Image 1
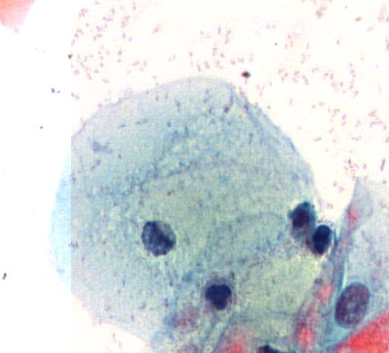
Papanicolaou-stained cervical smear.
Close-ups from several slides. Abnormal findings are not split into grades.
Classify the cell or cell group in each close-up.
Seen here: no epithelial abnormality (NILM).
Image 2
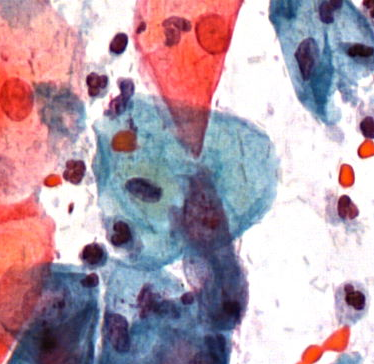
Read as no epithelial abnormality (NILM).
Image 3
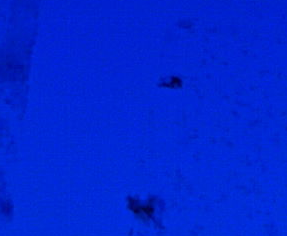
Unsuitable for assessment.
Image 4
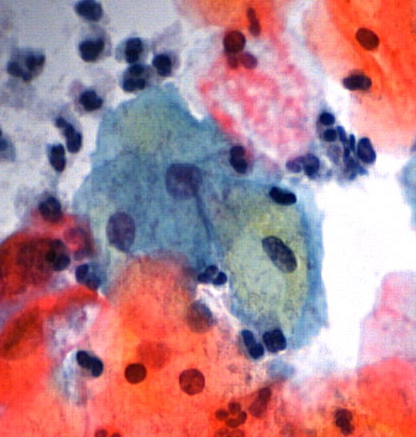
Interpretation: no epithelial abnormality (NILM).